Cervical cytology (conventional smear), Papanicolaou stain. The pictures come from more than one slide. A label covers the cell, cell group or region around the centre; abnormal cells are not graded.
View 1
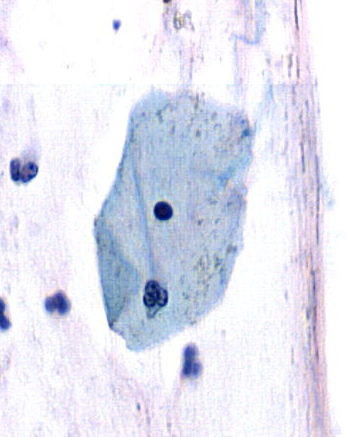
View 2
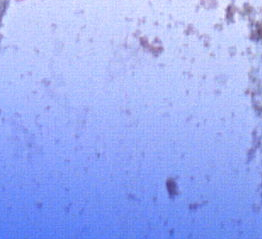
View 1: normal cells (NILM)
View 2: not suitable for evaluation